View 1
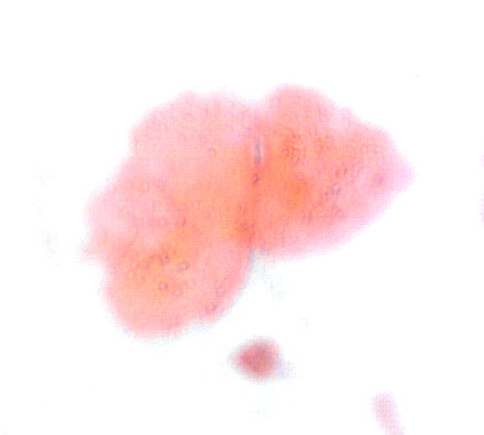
Papanicolaou-stained cervical smear.
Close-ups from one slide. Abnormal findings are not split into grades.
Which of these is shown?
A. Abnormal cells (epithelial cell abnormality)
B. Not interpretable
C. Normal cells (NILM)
B. Not interpretable
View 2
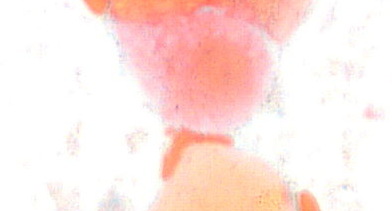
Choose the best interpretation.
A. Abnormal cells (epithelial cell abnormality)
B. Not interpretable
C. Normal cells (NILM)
B. Not interpretable
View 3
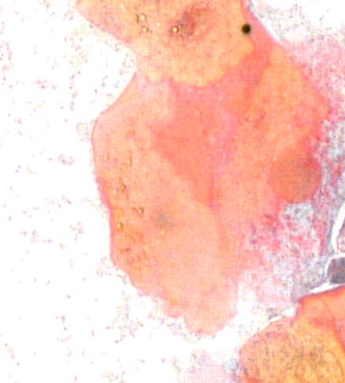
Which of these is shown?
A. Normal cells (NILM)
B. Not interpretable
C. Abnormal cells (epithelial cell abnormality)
B. Not interpretable